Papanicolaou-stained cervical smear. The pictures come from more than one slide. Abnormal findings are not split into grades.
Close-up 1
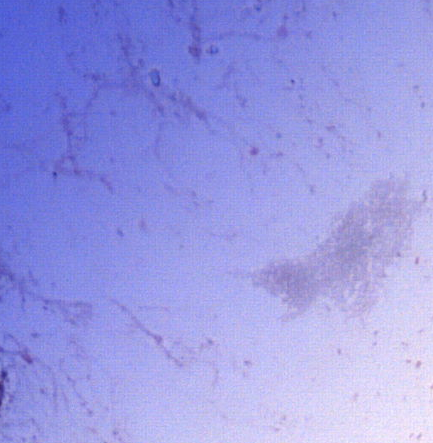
{"screening_result": "not interpretable"}
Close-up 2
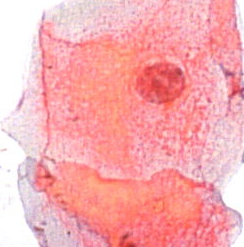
{"screening_result": "normal cells (NILM)"}
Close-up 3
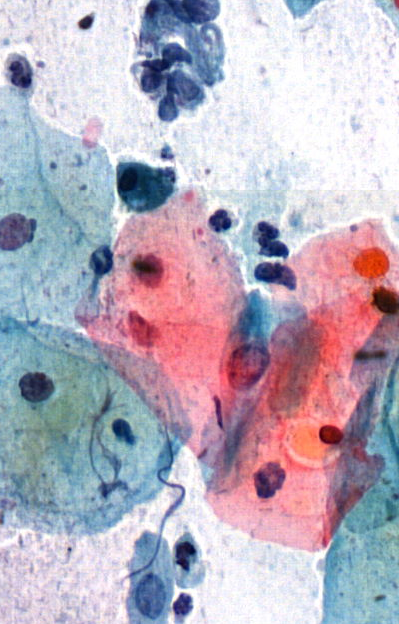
{"screening_result": "normal cells (NILM)"}
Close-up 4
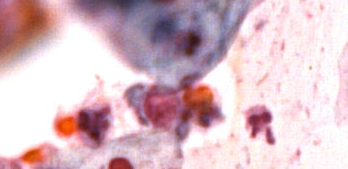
{"screening_result": "not interpretable"}
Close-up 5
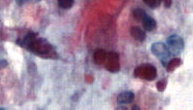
{"screening_result": "not interpretable"}